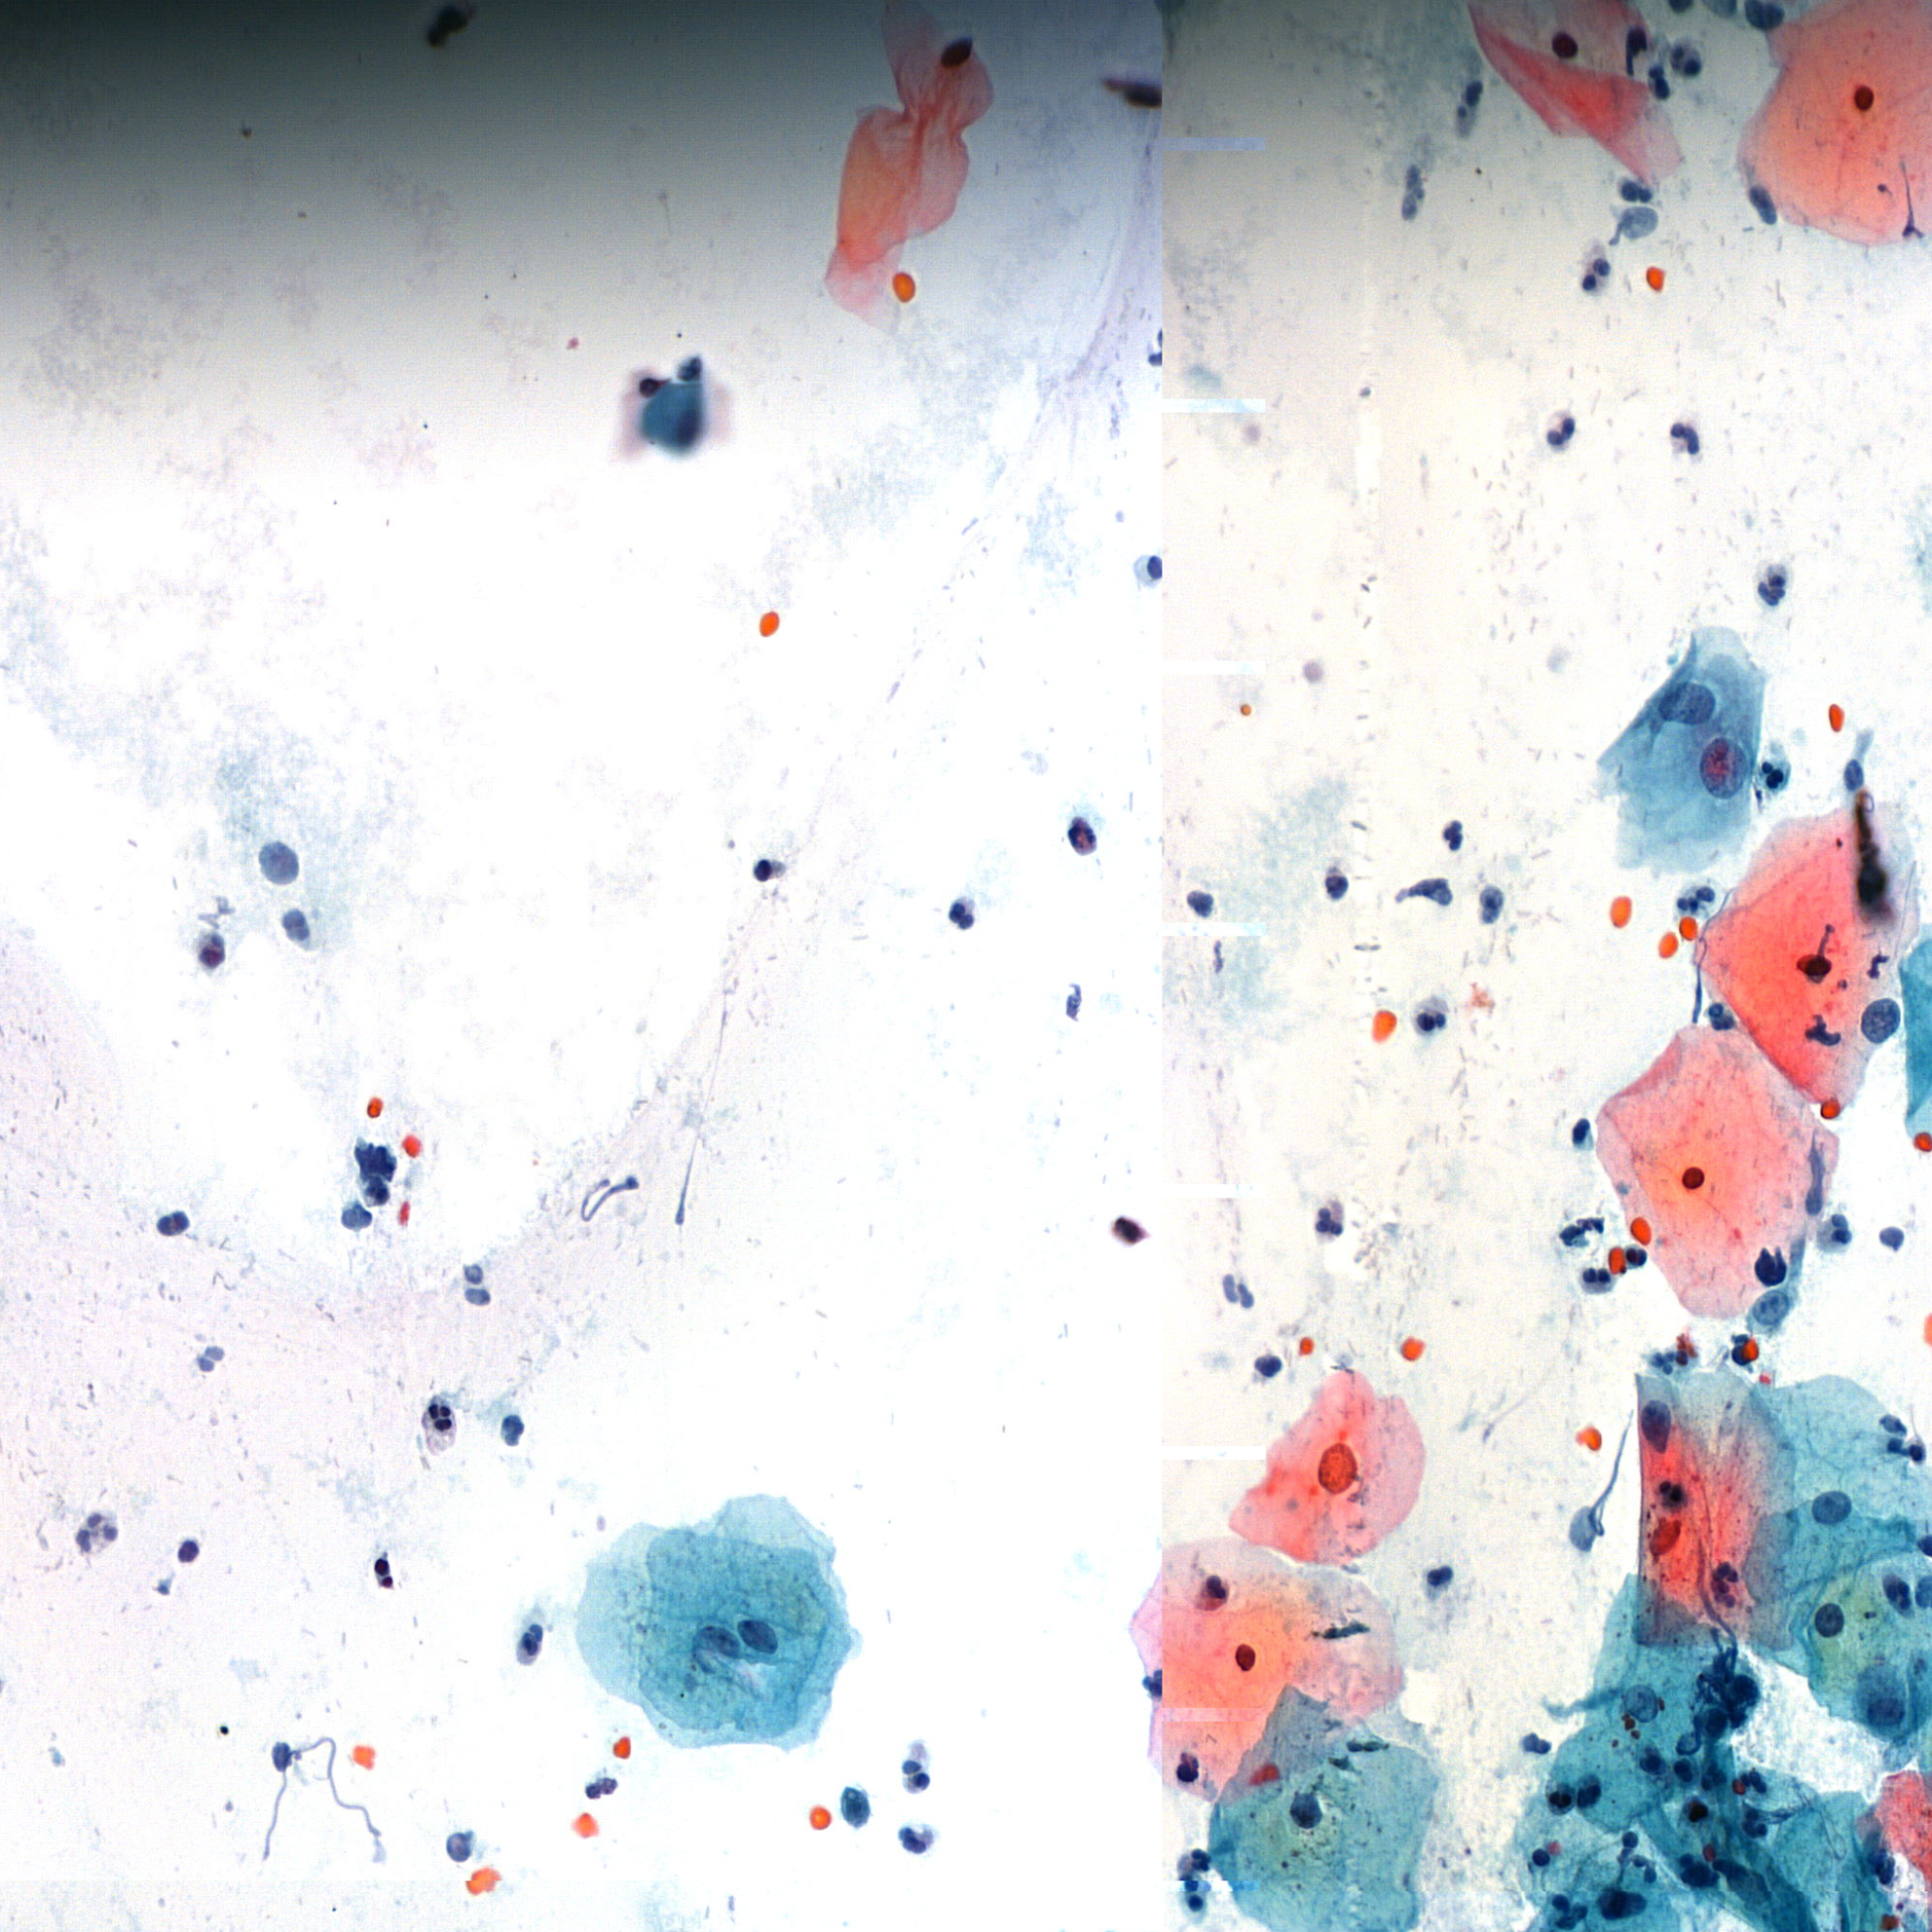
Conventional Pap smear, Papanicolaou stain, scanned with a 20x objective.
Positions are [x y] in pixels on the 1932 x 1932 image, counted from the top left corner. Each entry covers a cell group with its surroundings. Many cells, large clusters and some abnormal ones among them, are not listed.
Abnormal epithelial cells: [1689 748]
No epithelial abnormality (NILM): [1820 159]; [1716 1174]; [1351 1471]; [713 1623]